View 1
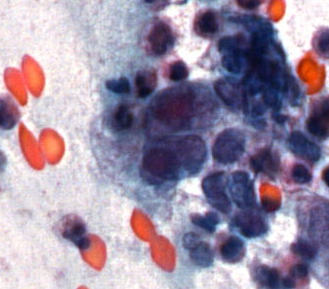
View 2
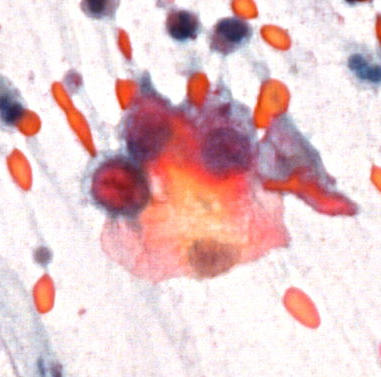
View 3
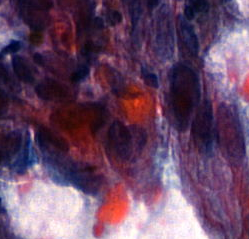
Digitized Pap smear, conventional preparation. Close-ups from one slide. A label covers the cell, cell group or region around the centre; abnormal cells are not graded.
View 1: abnormal cells (epithelial cell abnormality)
View 2: abnormal cells (epithelial cell abnormality)
View 3: abnormal cells (epithelial cell abnormality)